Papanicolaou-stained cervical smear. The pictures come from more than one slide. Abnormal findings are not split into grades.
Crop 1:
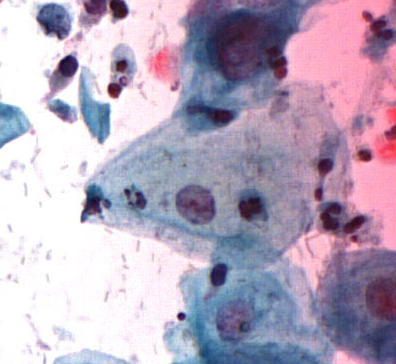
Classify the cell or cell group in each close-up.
Normal, NILM.
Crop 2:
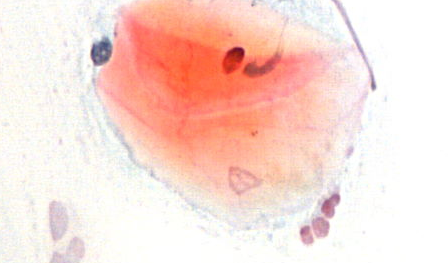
Interpretation: normal, NILM.